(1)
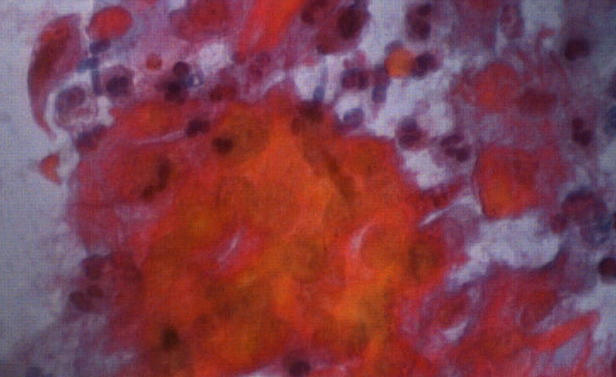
Digitized Pap smear, conventional preparation.
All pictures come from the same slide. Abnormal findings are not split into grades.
Not interpretable.
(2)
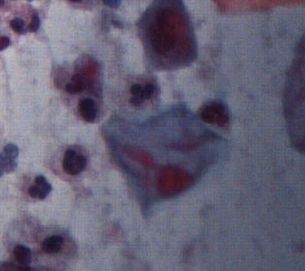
Not interpretable.
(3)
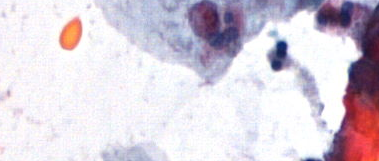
Not interpretable.
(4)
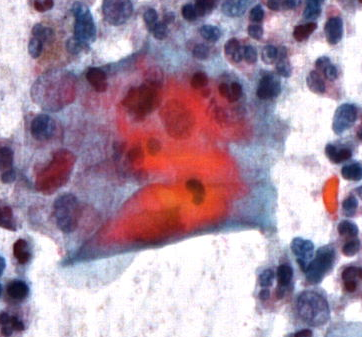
Abnormal cells (epithelial cell abnormality).
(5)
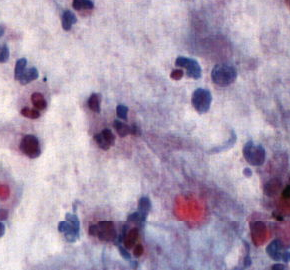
Classified as not interpretable.
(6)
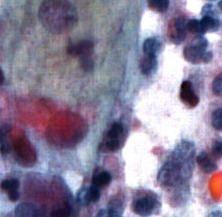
Not interpretable.
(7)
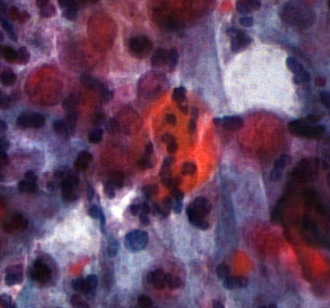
Read as abnormal cells (epithelial cell abnormality).
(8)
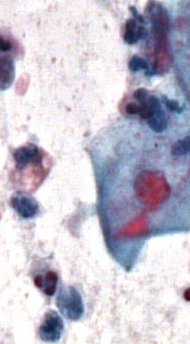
Read as not interpretable.